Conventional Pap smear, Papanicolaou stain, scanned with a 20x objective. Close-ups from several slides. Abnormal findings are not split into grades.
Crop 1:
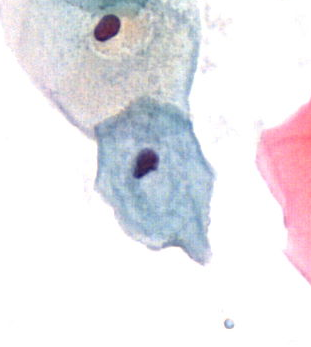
Screening result: normal, NILM
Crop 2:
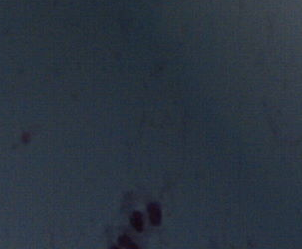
Screening result: not interpretable
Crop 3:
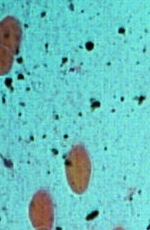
Screening result: not interpretable
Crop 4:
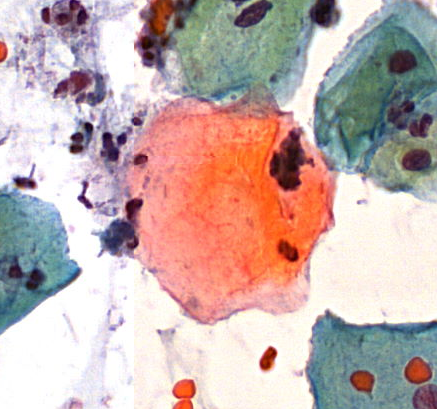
Screening result: normal, NILM
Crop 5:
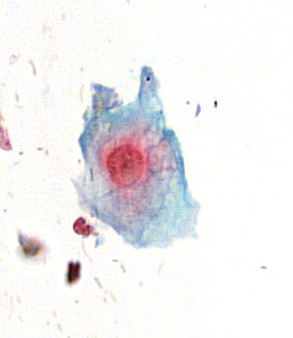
Screening result: normal, NILM
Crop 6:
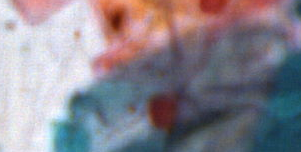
Screening result: not interpretable
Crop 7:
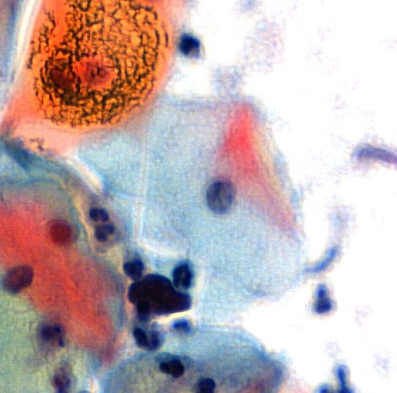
Screening result: not interpretable
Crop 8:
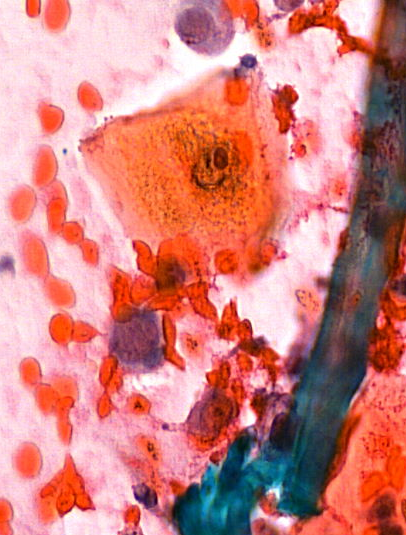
Screening result: abnormal cells (epithelial cell abnormality)